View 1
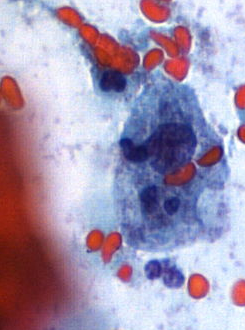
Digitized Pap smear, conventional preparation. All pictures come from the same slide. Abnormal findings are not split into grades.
Screening result: epithelial cell abnormality
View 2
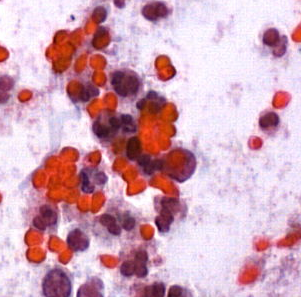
Screening result: not suitable for evaluation